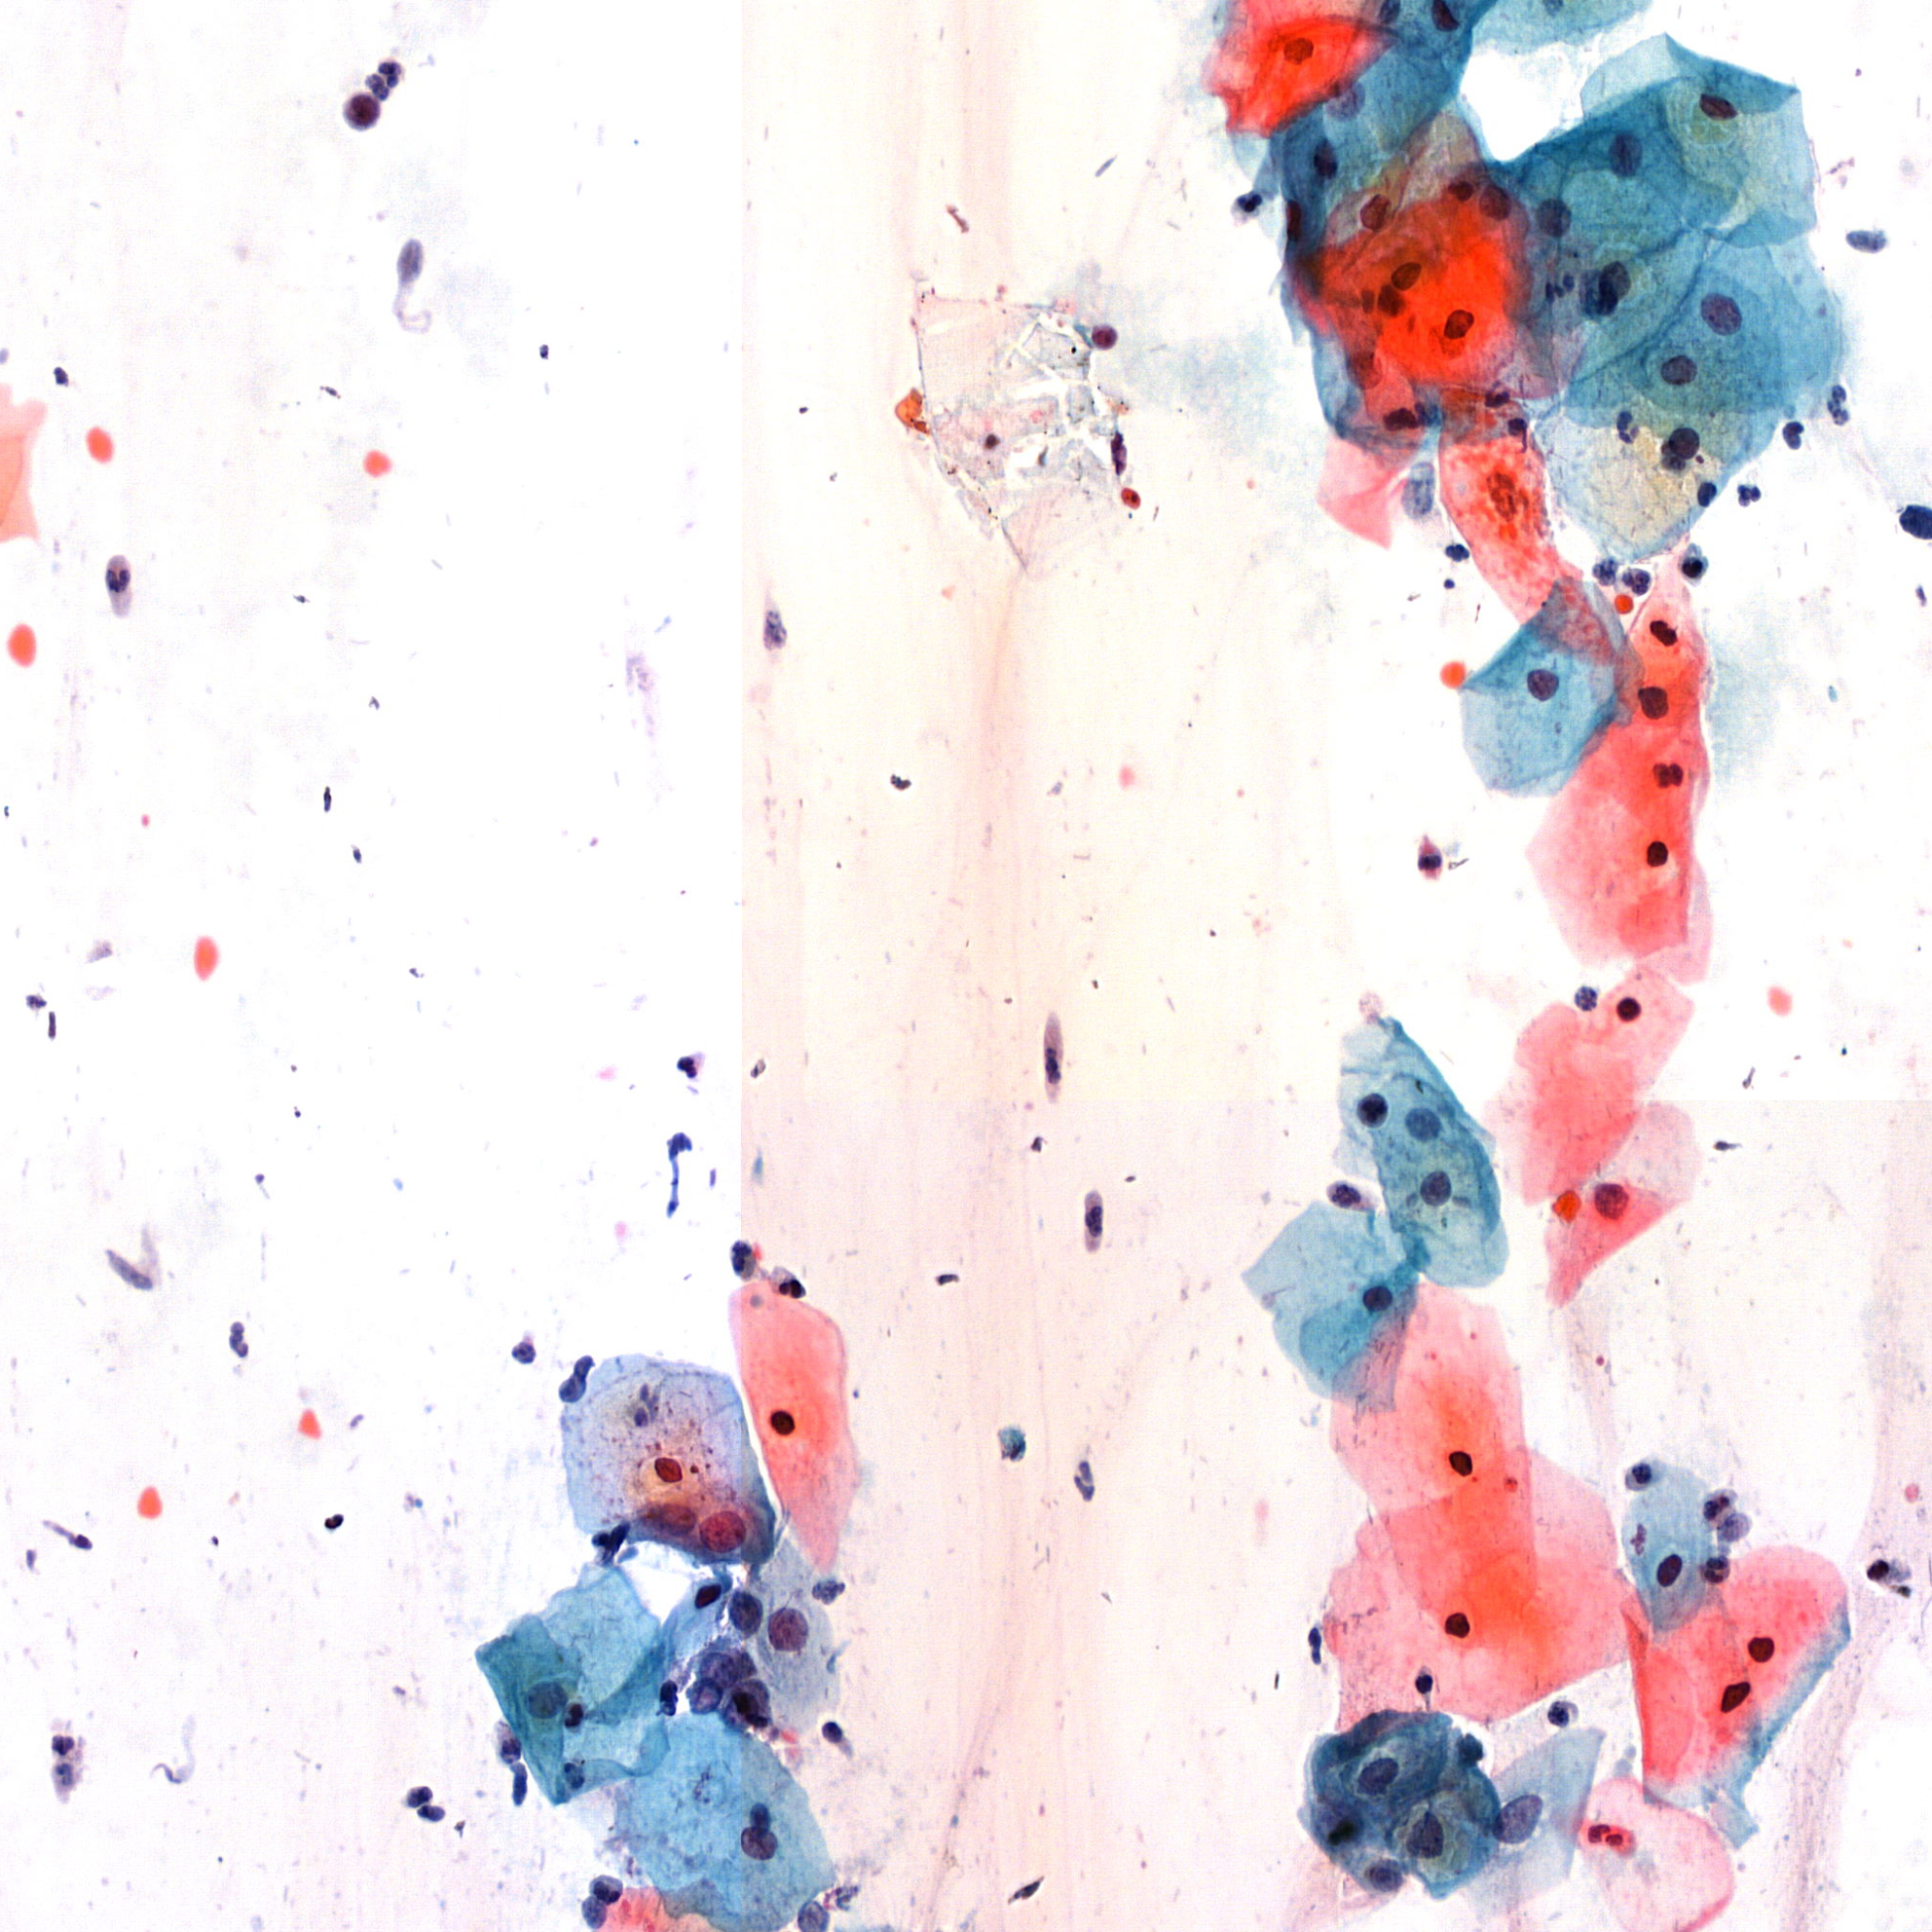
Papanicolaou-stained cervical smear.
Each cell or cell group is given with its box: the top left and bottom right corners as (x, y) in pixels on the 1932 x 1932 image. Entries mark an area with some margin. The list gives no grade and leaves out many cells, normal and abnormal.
1. No epithelial abnormality (NILM): (1550, 1384), (1932, 1853)
2. Abnormal cells (epithelial cell abnormality): (658, 1578), (918, 1799)